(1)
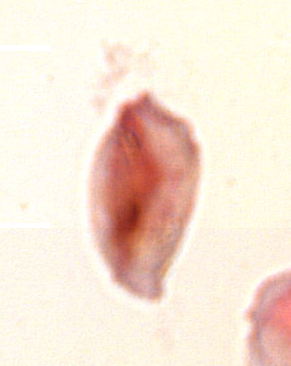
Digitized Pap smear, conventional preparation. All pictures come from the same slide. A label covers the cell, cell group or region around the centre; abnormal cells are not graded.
Seen here: not interpretable.
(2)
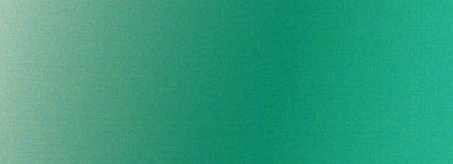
Interpretation: not interpretable.
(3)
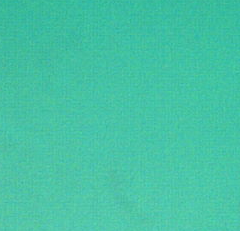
Interpretation: not interpretable.
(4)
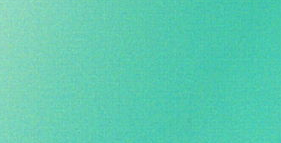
Interpretation: not interpretable.
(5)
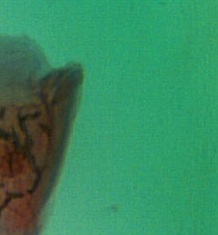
Seen here: not interpretable.